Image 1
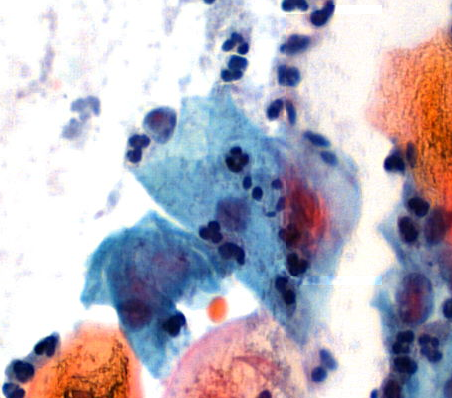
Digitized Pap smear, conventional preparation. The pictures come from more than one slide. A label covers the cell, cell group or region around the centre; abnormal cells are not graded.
Read as not interpretable.
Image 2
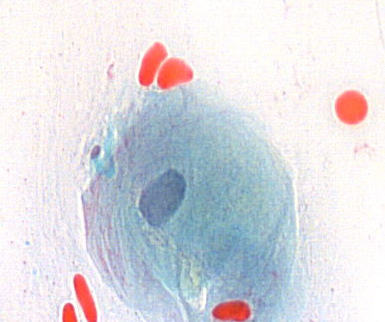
No epithelial abnormality (NILM).
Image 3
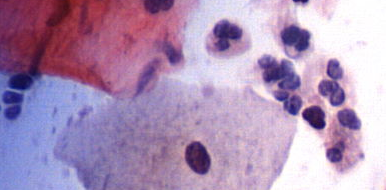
Classified as no epithelial abnormality (NILM).
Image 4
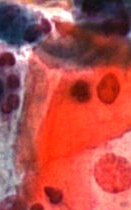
Classified as no epithelial abnormality (NILM).